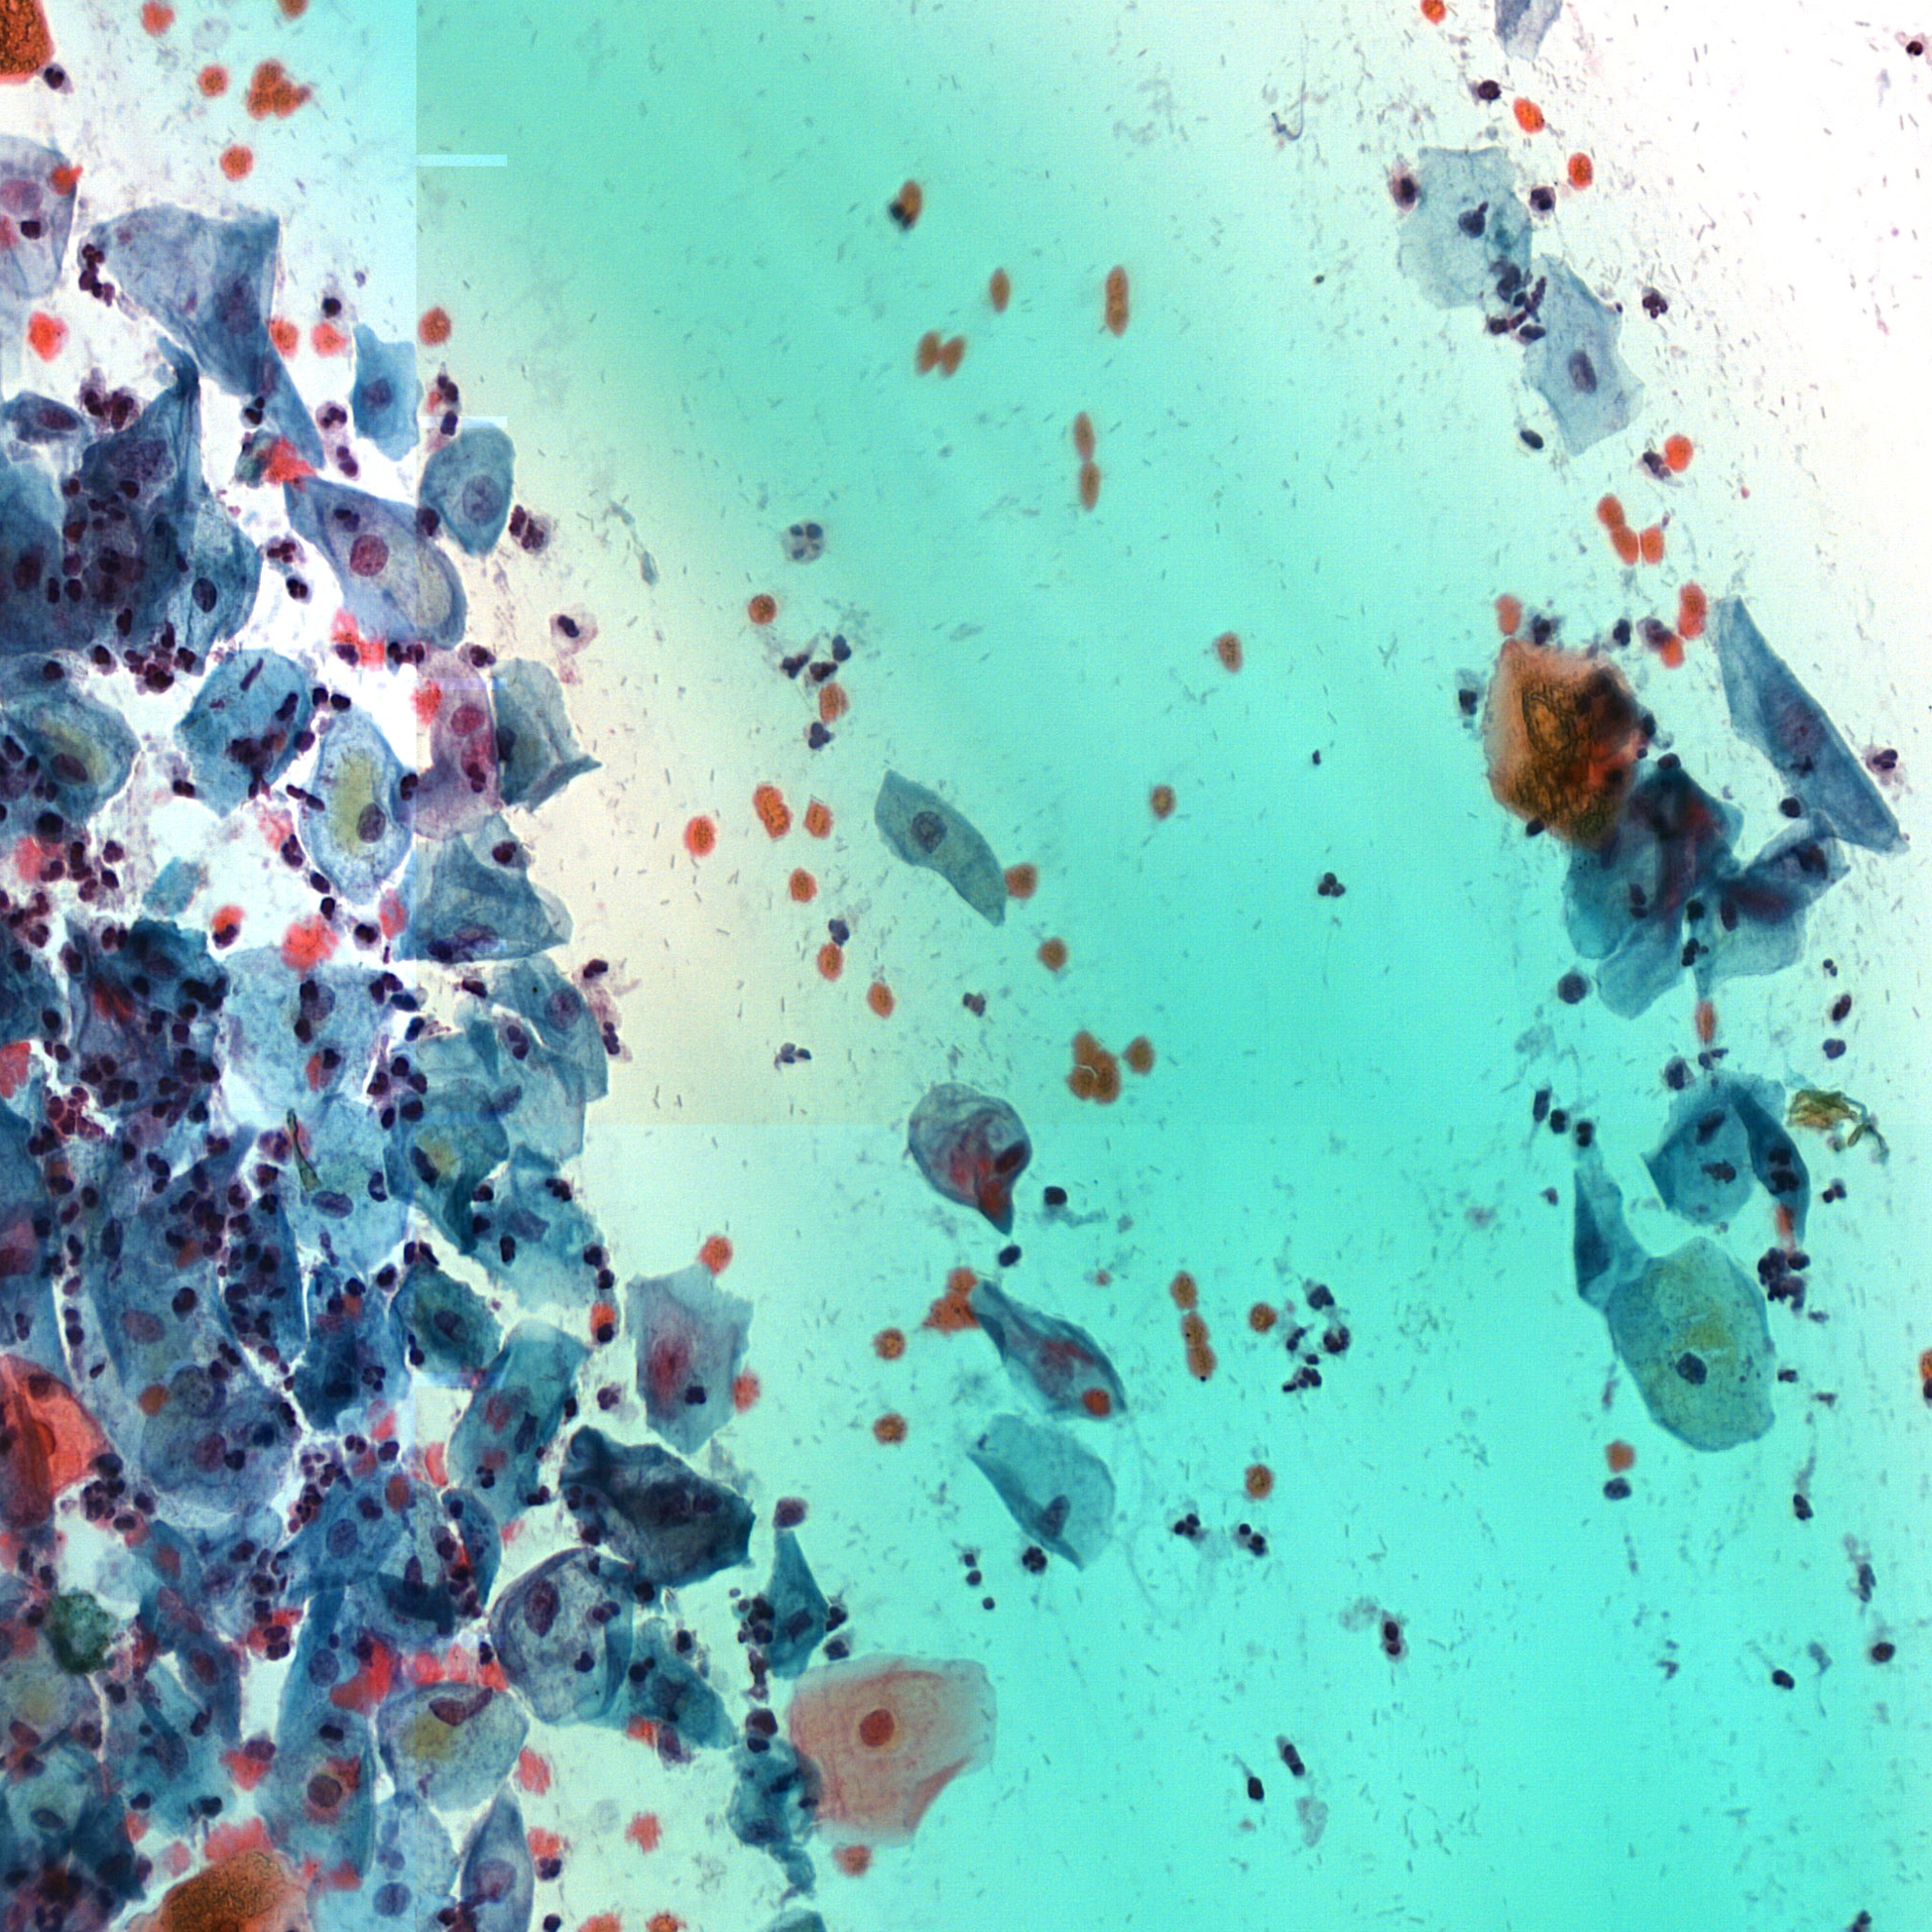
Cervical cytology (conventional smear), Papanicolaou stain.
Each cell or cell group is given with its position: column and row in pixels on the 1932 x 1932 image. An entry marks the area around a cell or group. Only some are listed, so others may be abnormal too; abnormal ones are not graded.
1. Normal, NILM: column 174, row 529
2. Normal, NILM: column 1783, row 731
3. Normal, NILM: column 60, row 769
4. Normal, NILM: column 918, row 825
5. Normal, NILM: column 697, row 1356
6. Normal, NILM: column 655, row 1507
7. Abnormal epithelial cells: column 599, row 1648